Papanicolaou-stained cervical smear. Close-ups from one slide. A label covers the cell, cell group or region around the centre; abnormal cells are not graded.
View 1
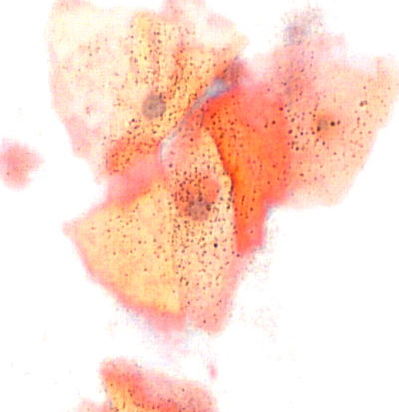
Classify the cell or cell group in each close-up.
Seen here: not suitable for evaluation.
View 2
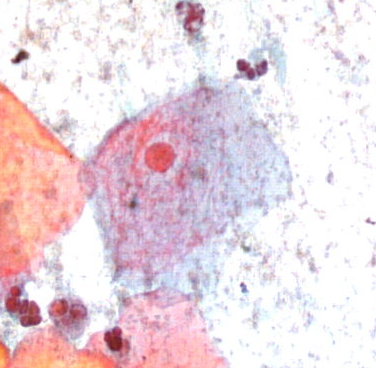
Normal, NILM.
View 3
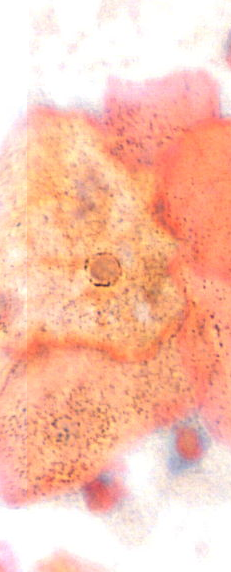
Read as not suitable for evaluation.
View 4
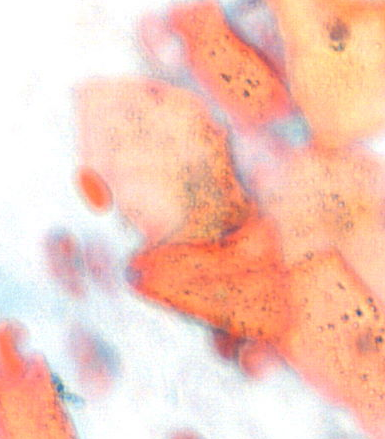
Not suitable for evaluation.